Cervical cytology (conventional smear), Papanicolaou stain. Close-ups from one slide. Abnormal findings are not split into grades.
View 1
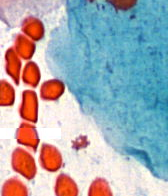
Screening result: unsuitable for assessment
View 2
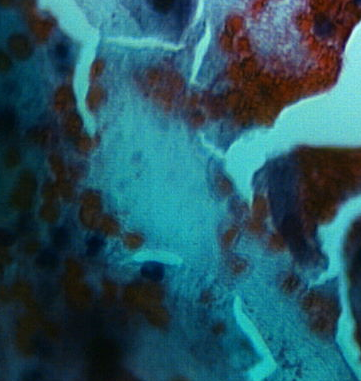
Screening result: unsuitable for assessment
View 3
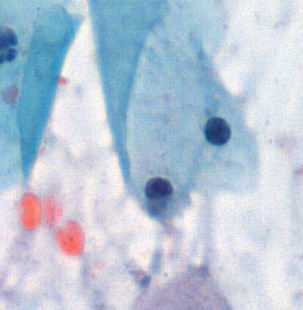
Screening result: negative for intraepithelial lesion or malignancy (NILM)
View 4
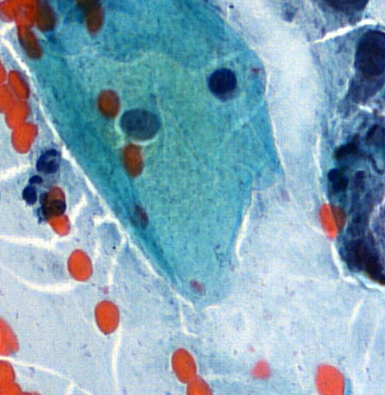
Screening result: negative for intraepithelial lesion or malignancy (NILM)
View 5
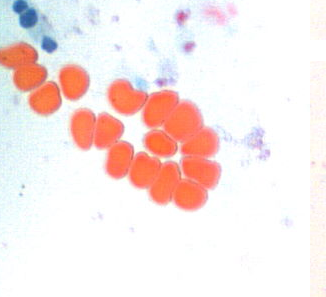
Screening result: unsuitable for assessment